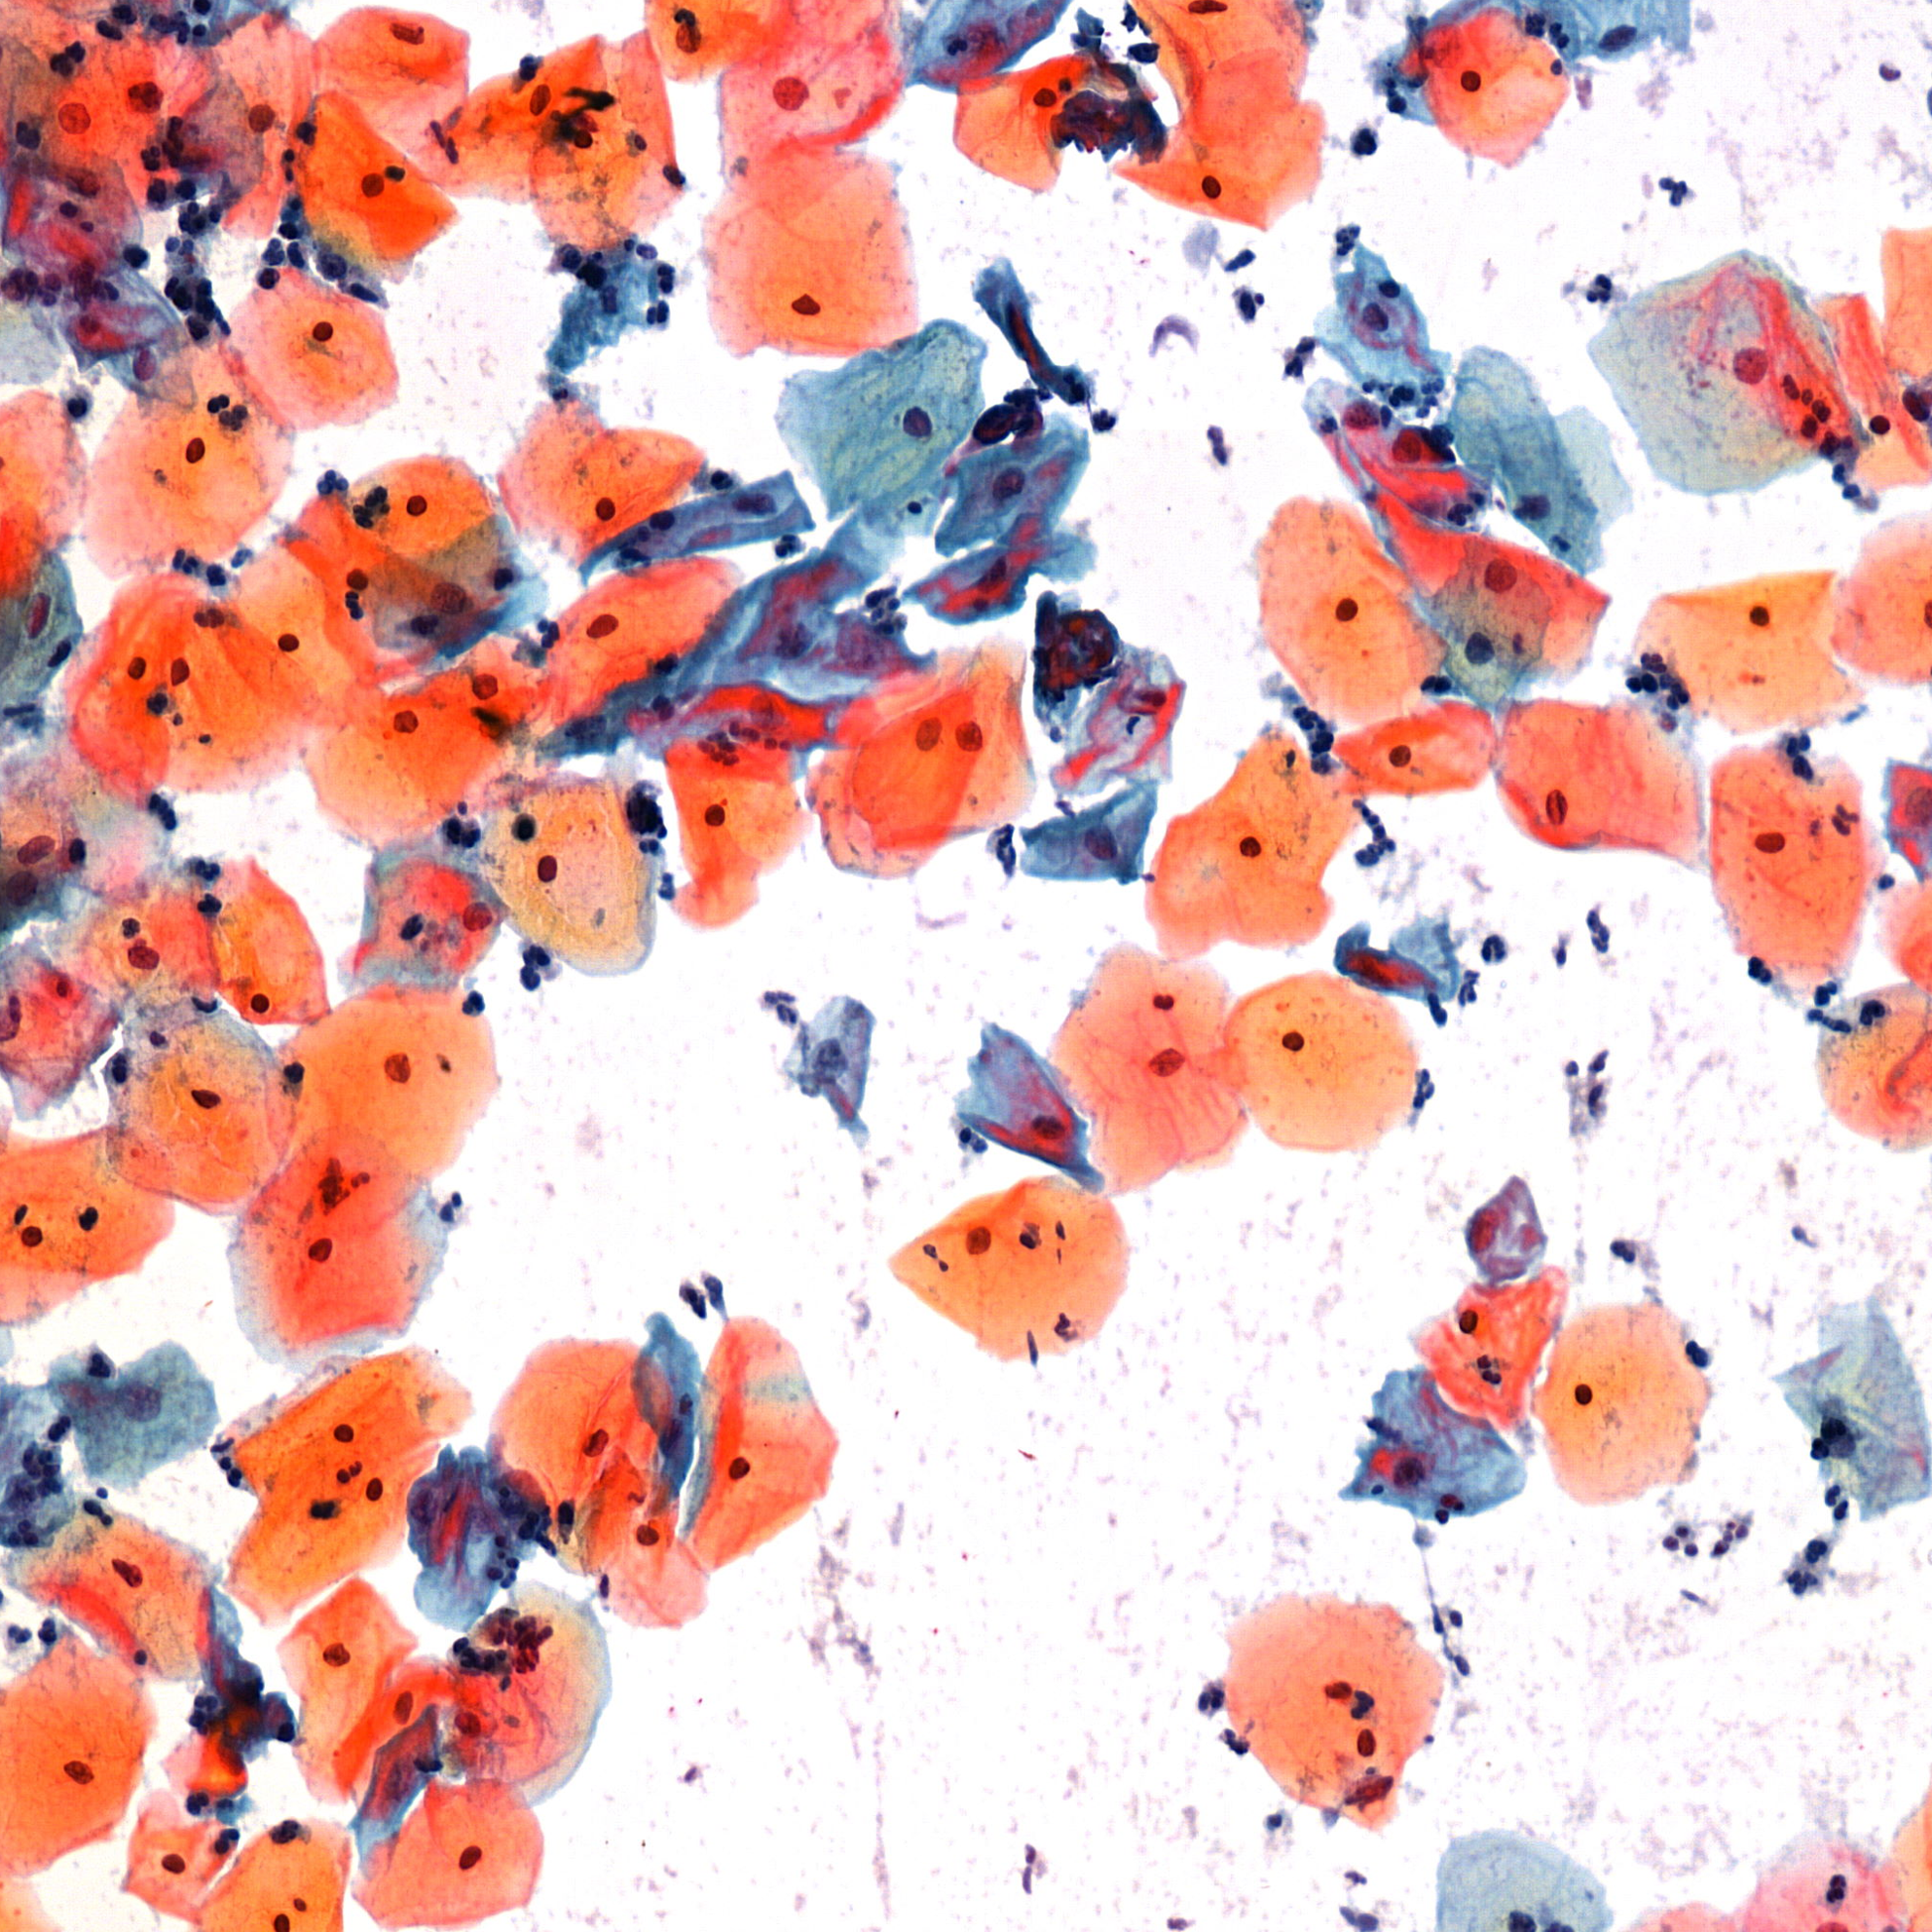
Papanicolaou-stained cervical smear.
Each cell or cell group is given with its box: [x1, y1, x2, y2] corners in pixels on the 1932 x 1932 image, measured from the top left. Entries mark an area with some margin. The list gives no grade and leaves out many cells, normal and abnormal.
- [1393, 0, 1784, 143]: negative for intraepithelial lesion or malignancy (NILM)
- [821, 0, 1148, 172]: negative for intraepithelial lesion or malignancy (NILM)
- [266, 441, 631, 771]: negative for intraepithelial lesion or malignancy (NILM)
- [1267, 1282, 1616, 1608]: negative for intraepithelial lesion or malignancy (NILM)